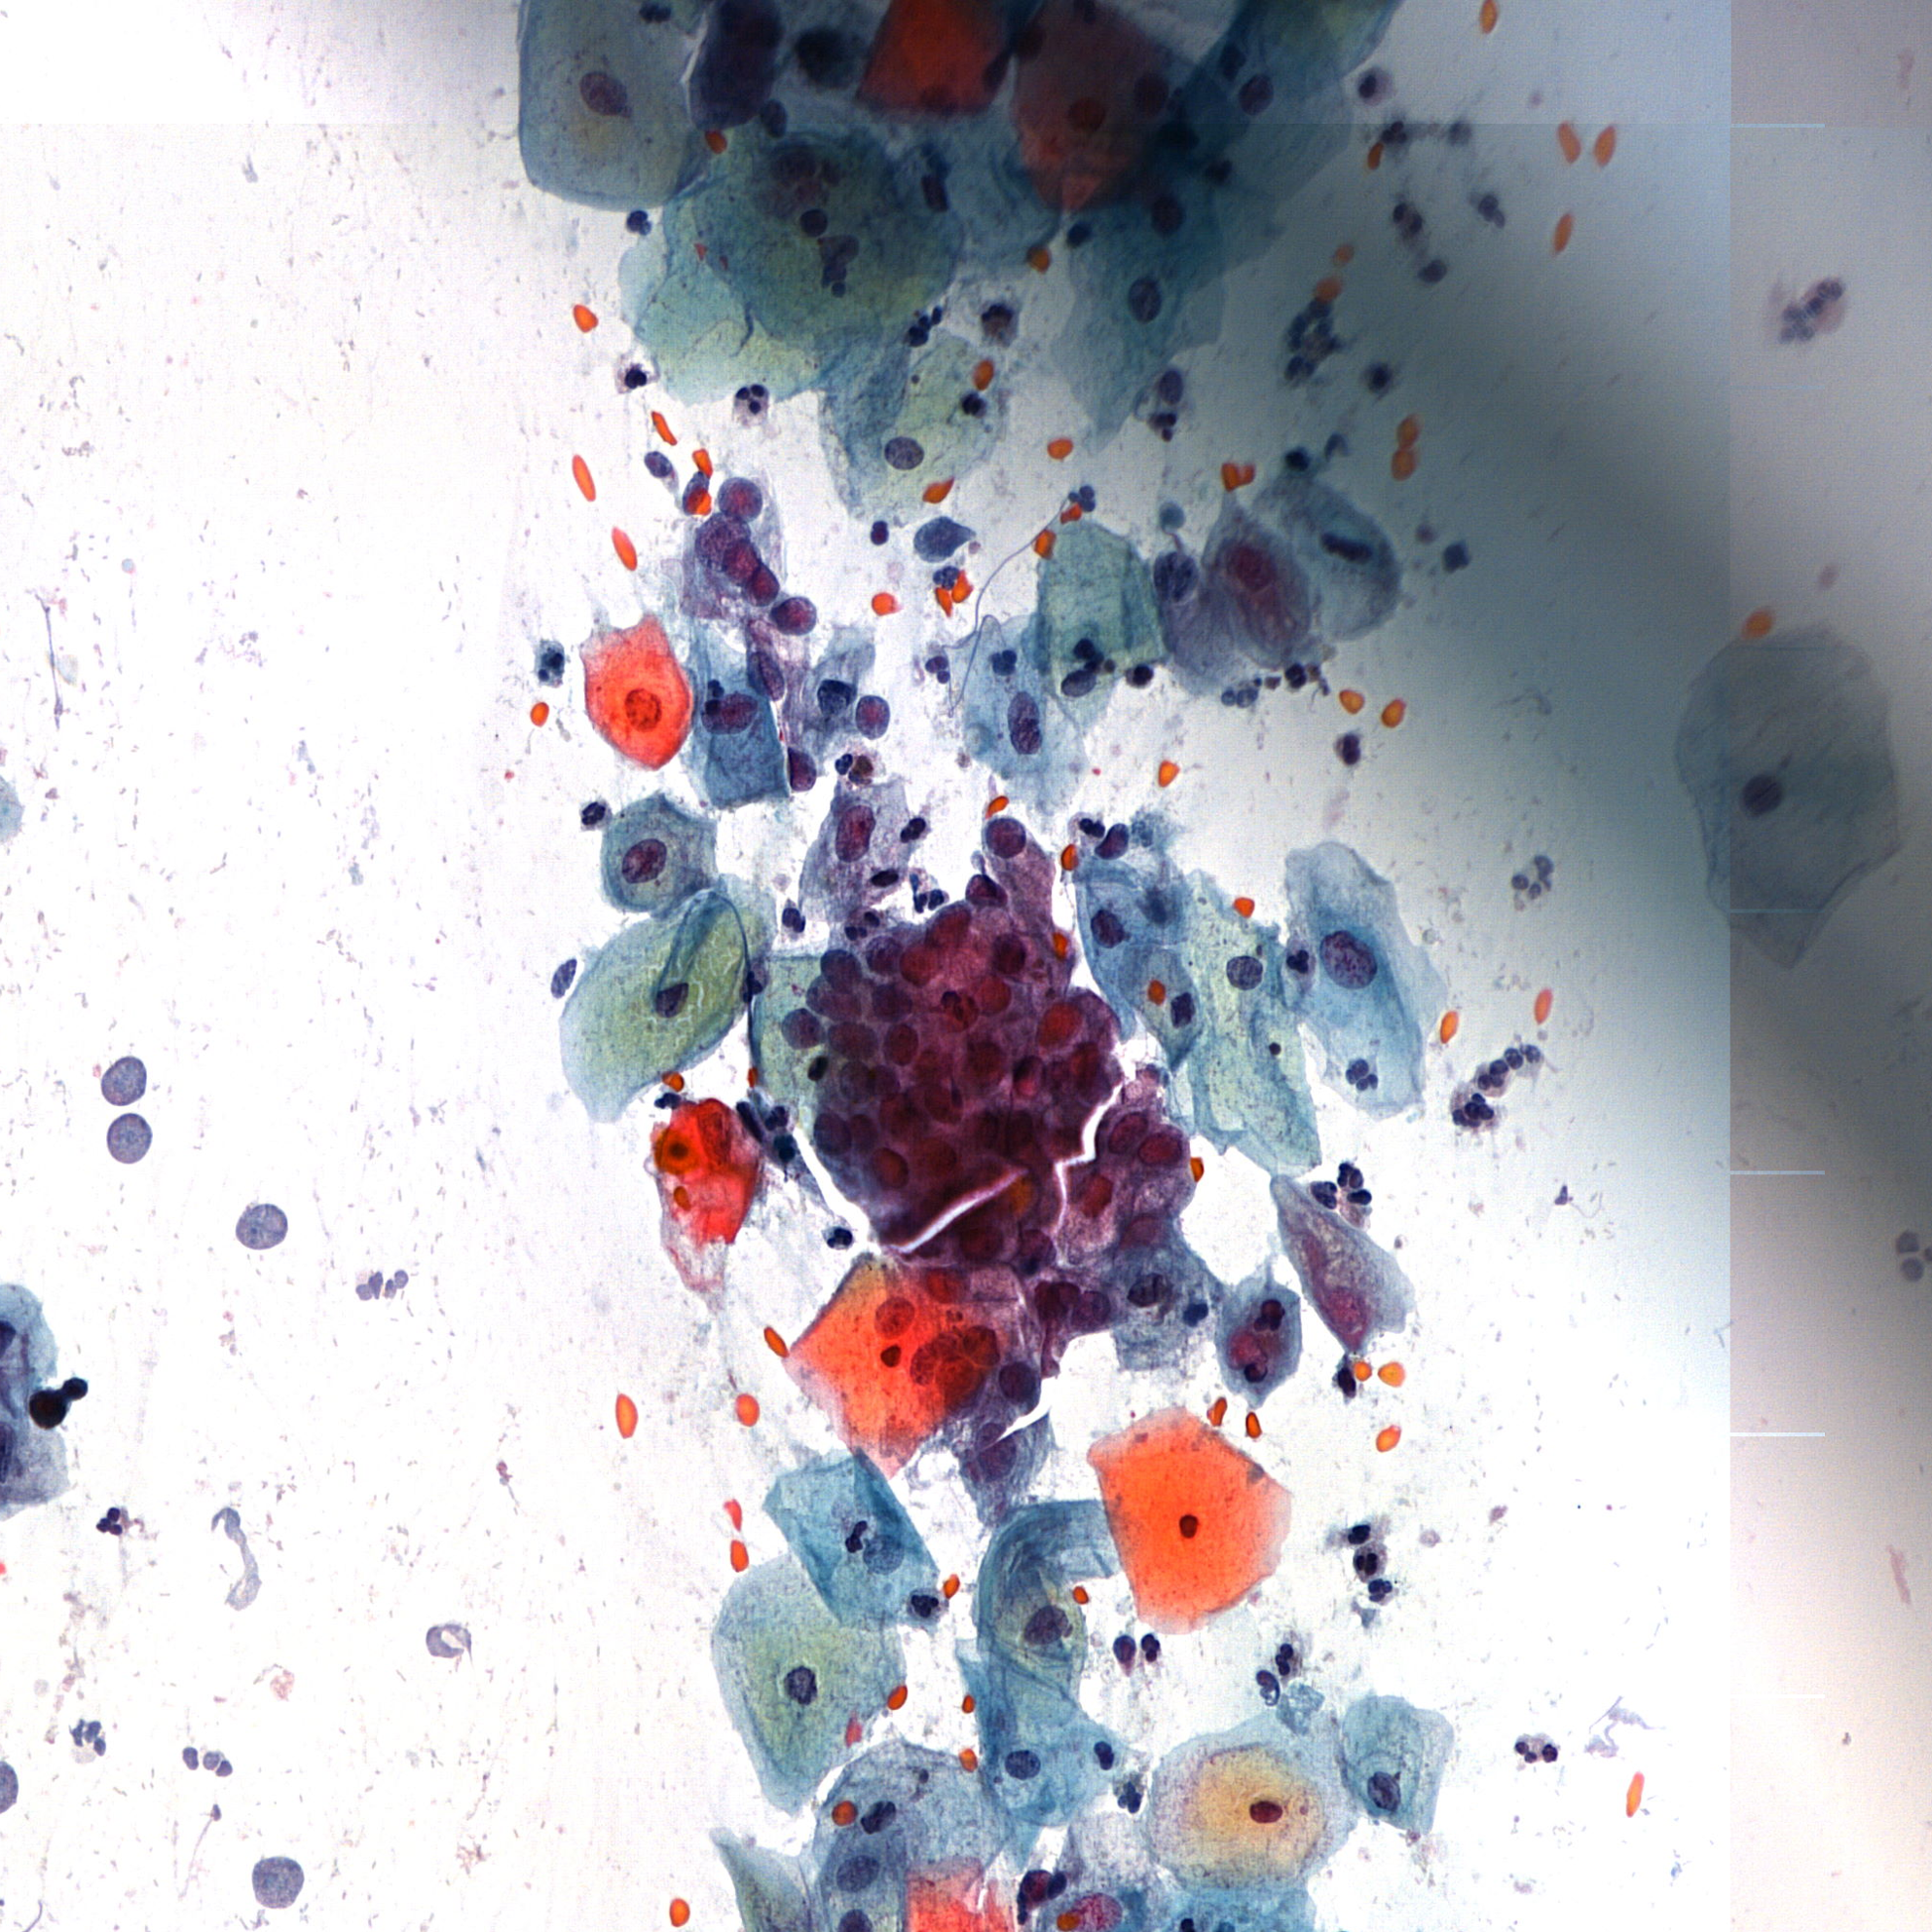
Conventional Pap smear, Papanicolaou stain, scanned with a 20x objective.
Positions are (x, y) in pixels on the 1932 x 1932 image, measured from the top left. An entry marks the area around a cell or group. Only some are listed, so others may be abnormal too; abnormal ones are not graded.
Abnormal cells (epithelial cell abnormality): (845, 685)
Normal, NILM: (631, 143); (825, 1639)